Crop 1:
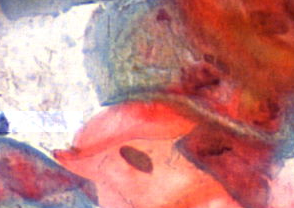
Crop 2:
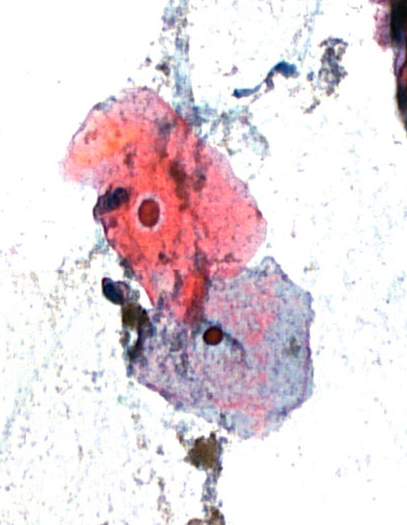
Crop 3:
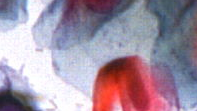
Conventional Pap smear, Papanicolaou stain, scanned with a 20x objective.
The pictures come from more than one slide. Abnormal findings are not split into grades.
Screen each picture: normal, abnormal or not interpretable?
Crop 1: no epithelial abnormality (NILM)
Crop 2: no epithelial abnormality (NILM)
Crop 3: not suitable for evaluation